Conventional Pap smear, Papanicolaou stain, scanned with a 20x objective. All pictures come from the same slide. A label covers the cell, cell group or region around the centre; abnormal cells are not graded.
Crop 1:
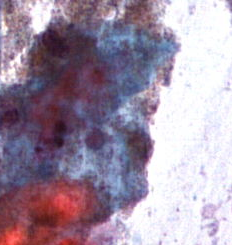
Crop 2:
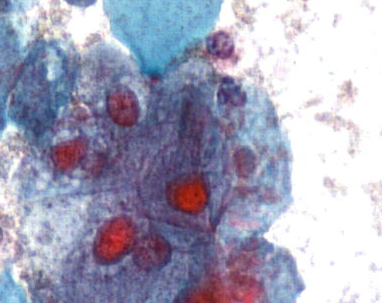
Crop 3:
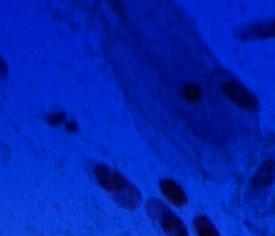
Crop 1: unsuitable for assessment
Crop 2: negative for intraepithelial lesion or malignancy (NILM)
Crop 3: unsuitable for assessment